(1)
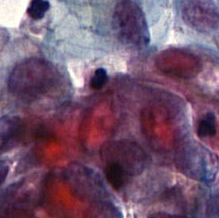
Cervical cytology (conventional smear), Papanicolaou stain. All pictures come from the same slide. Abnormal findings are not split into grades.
Seen here: epithelial cell abnormality.
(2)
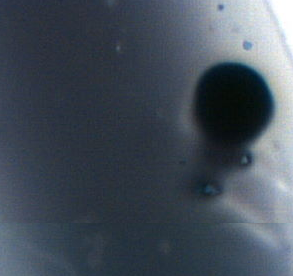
Interpretation: not interpretable.
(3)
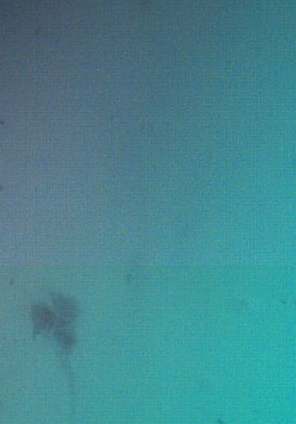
Seen here: not interpretable.
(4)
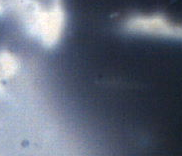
Read as not interpretable.
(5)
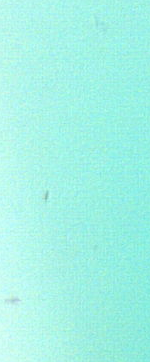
Seen here: not interpretable.
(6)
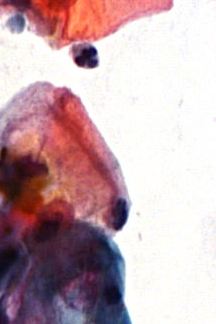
Read as epithelial cell abnormality.
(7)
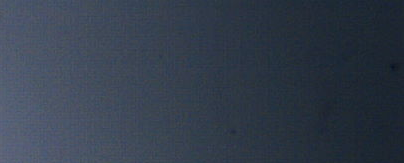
Not interpretable.
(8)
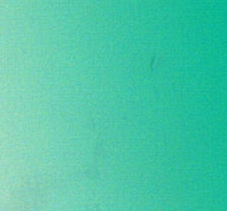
Read as not interpretable.